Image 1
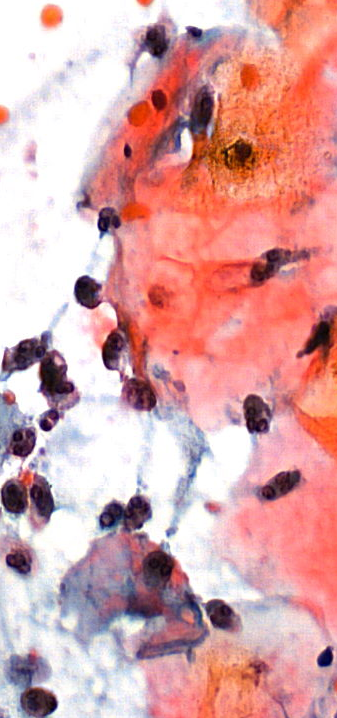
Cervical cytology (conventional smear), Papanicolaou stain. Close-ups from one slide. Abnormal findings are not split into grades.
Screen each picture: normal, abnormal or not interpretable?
Interpretation: normal cells (NILM).
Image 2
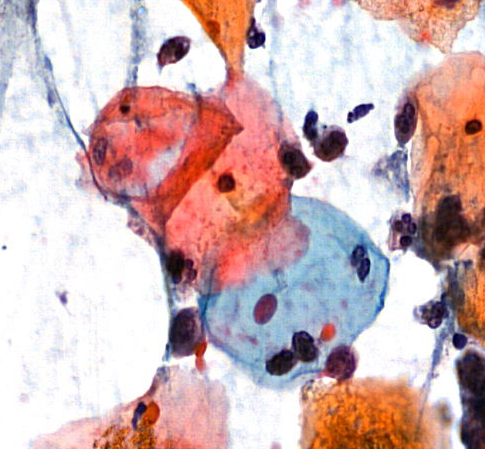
Seen here: normal cells (NILM).
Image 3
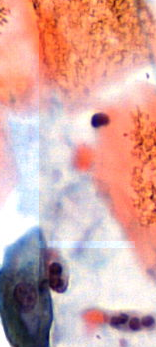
Classified as normal cells (NILM).
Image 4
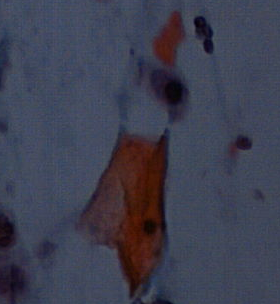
Normal cells (NILM).
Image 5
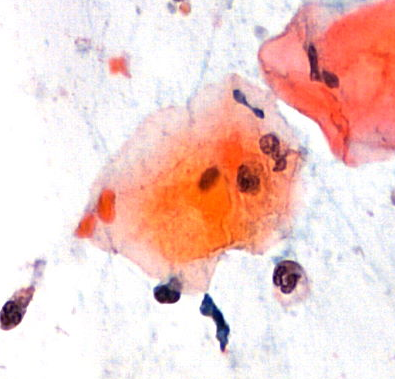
Interpretation: normal cells (NILM).